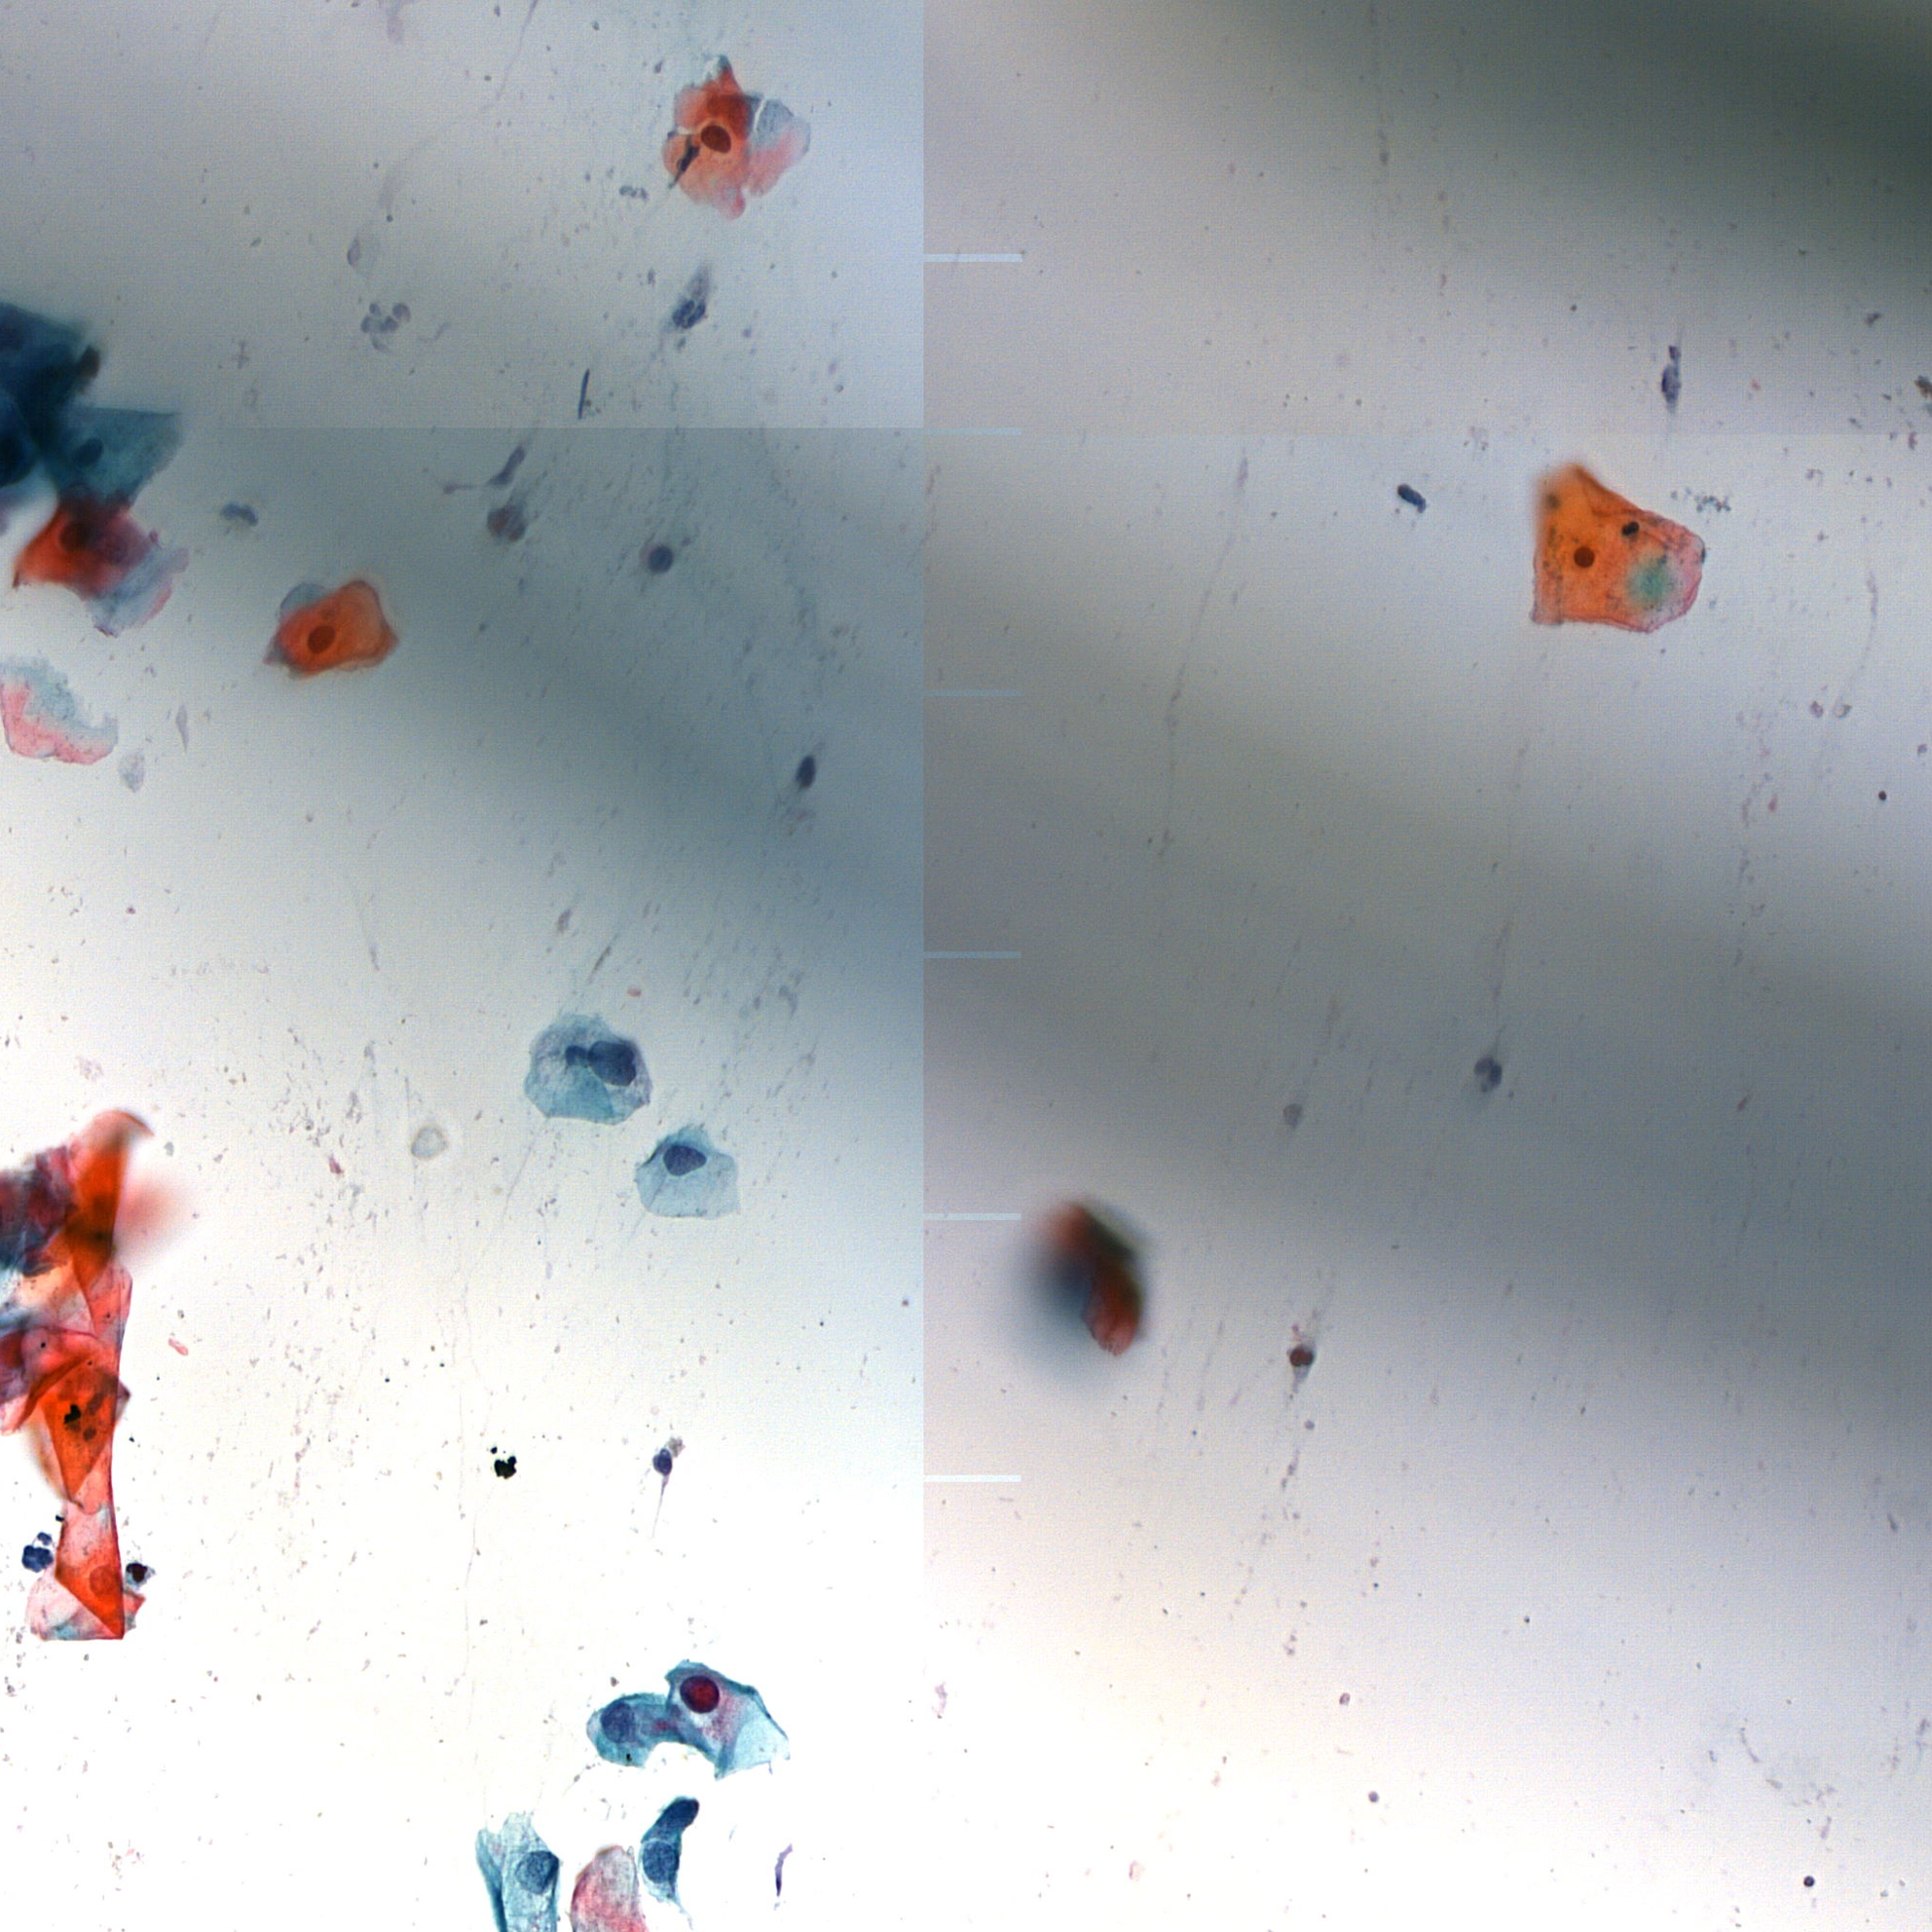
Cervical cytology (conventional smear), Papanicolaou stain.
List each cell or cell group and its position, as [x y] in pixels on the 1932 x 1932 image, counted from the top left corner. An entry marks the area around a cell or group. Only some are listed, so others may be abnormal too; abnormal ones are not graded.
- [94 444]: normal cells (NILM)
- [1607 561]: normal cells (NILM)
- [585 1076]: abnormal epithelial cells
- [685 1176]: abnormal epithelial cells
- [687 1719]: abnormal epithelial cells